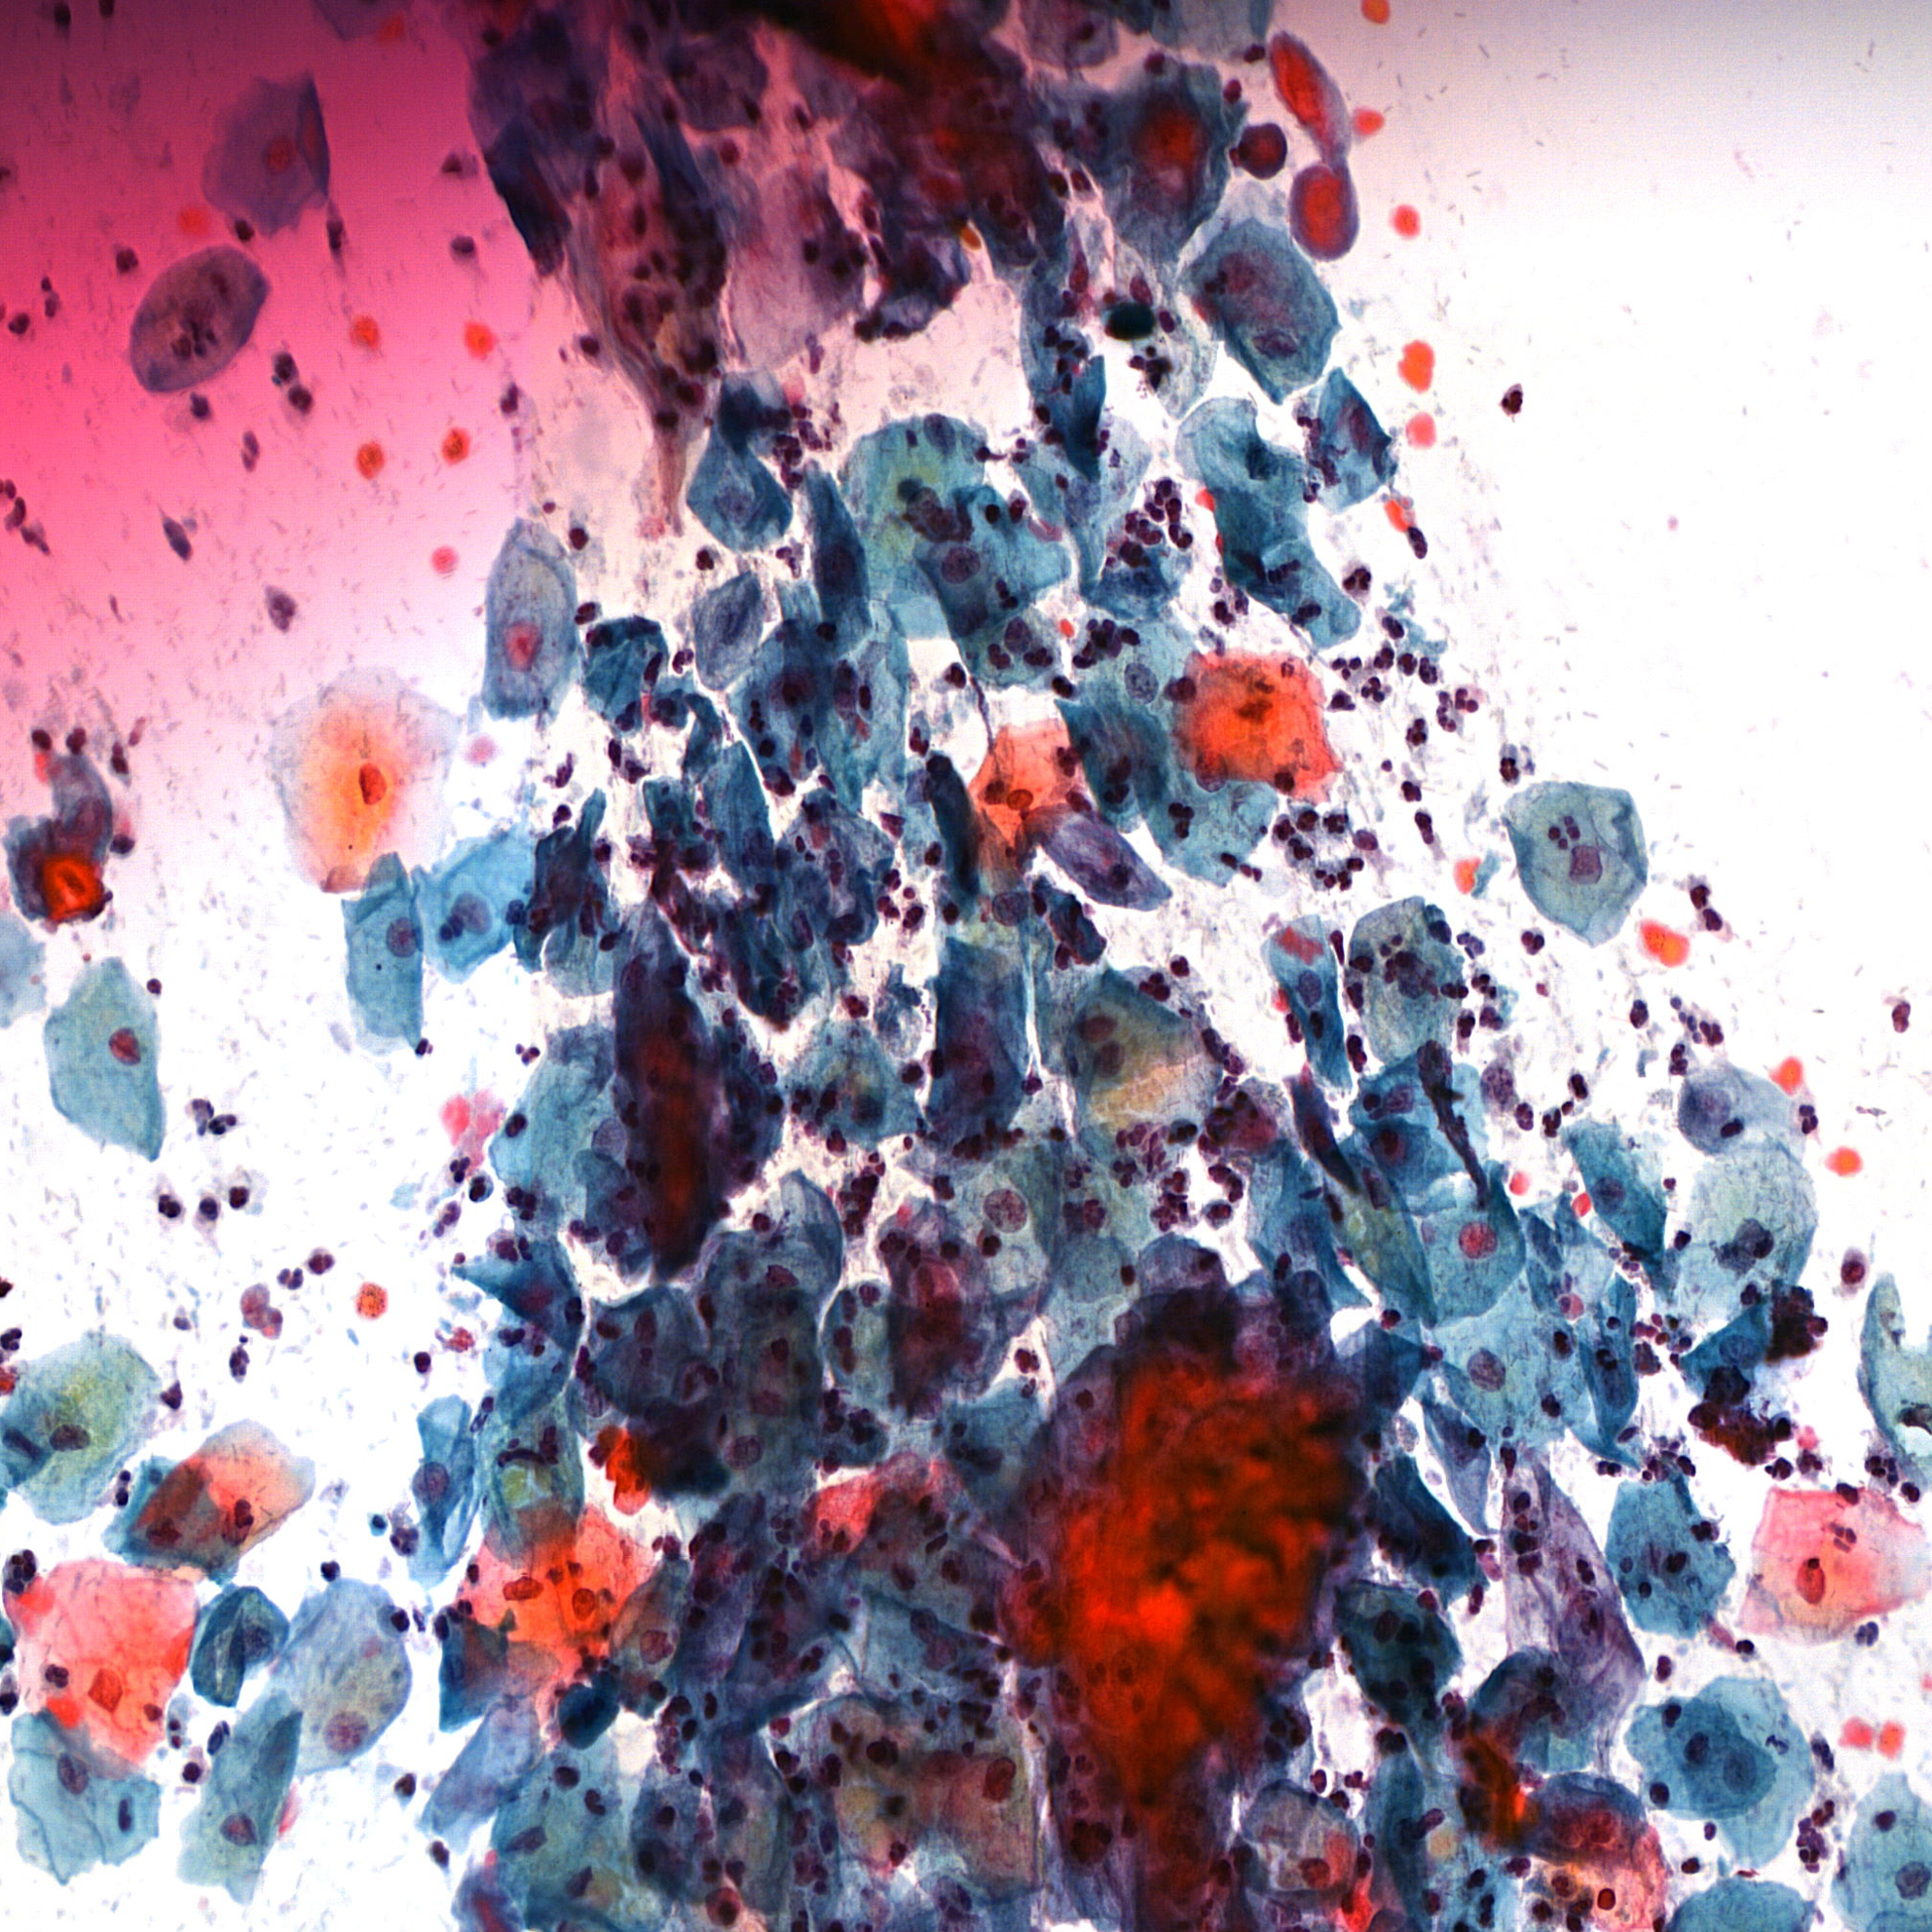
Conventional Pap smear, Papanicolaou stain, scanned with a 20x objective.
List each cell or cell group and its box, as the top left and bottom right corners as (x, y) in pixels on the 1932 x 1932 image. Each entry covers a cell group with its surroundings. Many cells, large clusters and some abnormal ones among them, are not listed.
Abnormal epithelial cells at (1099, 132), (1429, 477)
Normal cells (NILM) at (740, 333), (1149, 717)
Normal cells (NILM) at (674, 519), (988, 848)
Normal cells (NILM) at (1416, 691), (1737, 1034)
Abnormal epithelial cells at (1259, 814), (1548, 1165)
Abnormal epithelial cells at (1354, 1107), (1698, 1405)
Normal cells (NILM) at (32, 1343), (402, 1668)
Normal cells (NILM) at (1670, 1407), (1931, 1725)